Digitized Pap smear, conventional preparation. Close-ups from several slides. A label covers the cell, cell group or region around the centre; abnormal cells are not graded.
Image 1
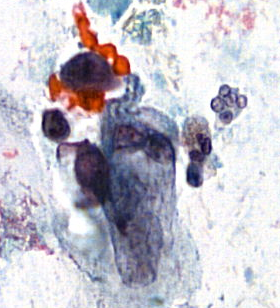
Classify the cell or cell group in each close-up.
Seen here: negative for intraepithelial lesion or malignancy (NILM).
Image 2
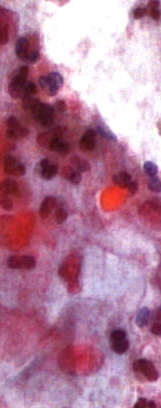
Read as unsuitable for assessment.
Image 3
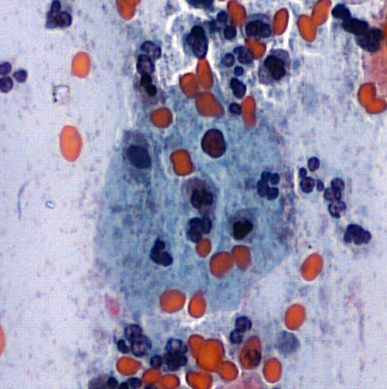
Classified as unsuitable for assessment.
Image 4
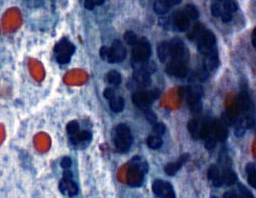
Seen here: unsuitable for assessment.